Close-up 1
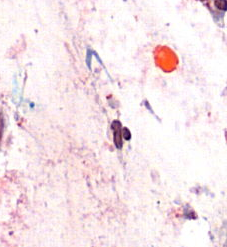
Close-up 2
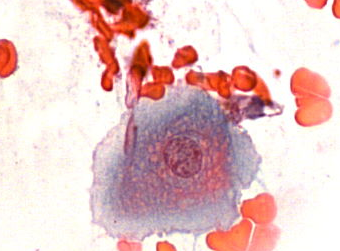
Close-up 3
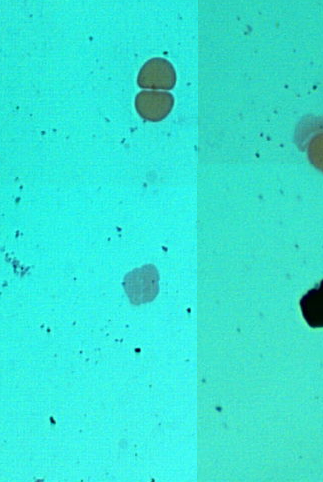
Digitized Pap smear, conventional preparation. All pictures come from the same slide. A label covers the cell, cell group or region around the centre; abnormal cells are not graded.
{"close-up_1": "not interpretable", "close-up_2": "abnormal cells (epithelial cell abnormality)", "close-up_3": "not interpretable"}